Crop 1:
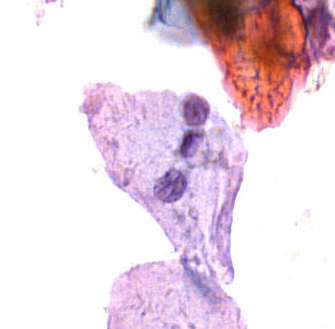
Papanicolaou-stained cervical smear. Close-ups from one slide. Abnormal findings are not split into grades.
Read as negative for intraepithelial lesion or malignancy (NILM).
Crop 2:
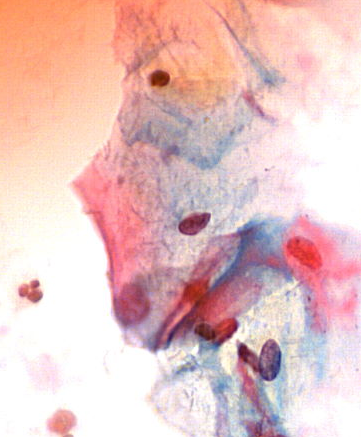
Seen here: negative for intraepithelial lesion or malignancy (NILM).
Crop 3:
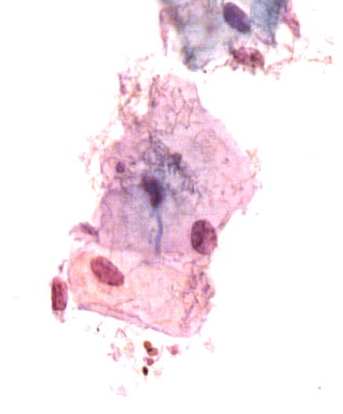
Classified as negative for intraepithelial lesion or malignancy (NILM).
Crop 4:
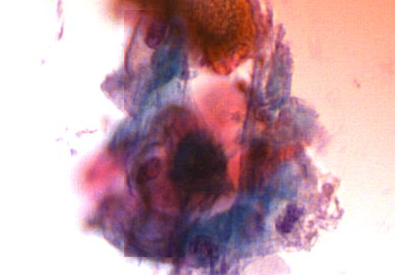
Seen here: not suitable for evaluation.